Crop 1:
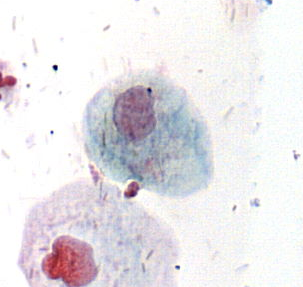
Cervical cytology (conventional smear), Papanicolaou stain.
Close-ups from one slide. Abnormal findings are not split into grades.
Screening result: abnormal epithelial cells
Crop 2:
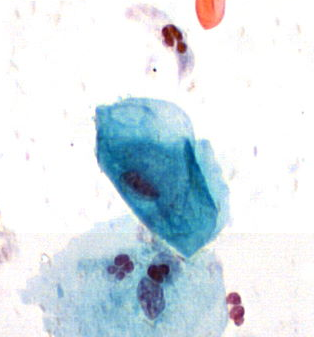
Screening result: no epithelial abnormality (NILM)
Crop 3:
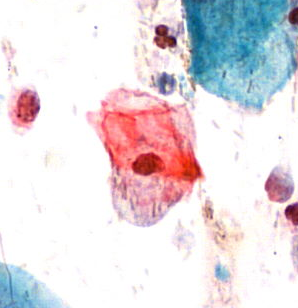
Screening result: no epithelial abnormality (NILM)
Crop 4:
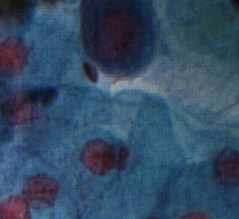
Screening result: no epithelial abnormality (NILM)